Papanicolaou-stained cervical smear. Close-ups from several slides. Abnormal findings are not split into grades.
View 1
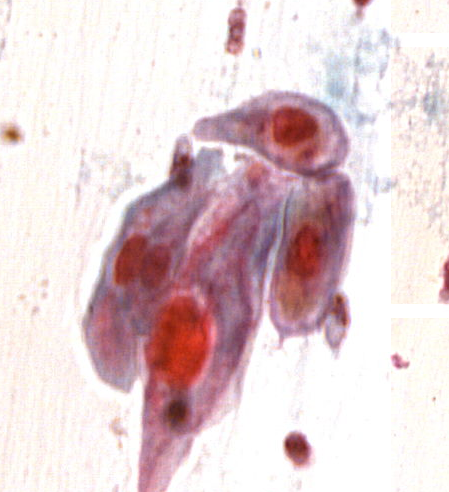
{"screening_result": "abnormal cells (epithelial cell abnormality)"}
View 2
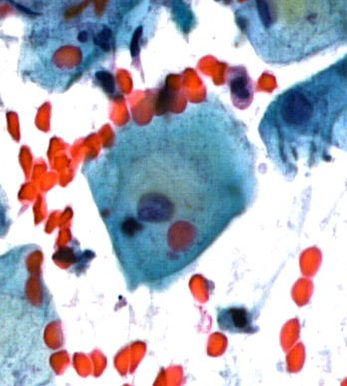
{"screening_result": "normal cells (NILM)"}
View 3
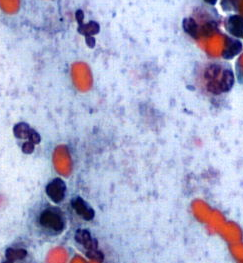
{"screening_result": "not interpretable"}
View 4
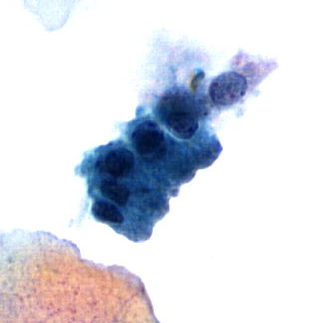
{"screening_result": "normal cells (NILM)"}